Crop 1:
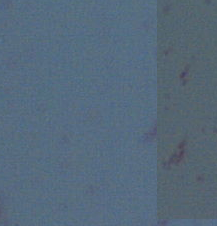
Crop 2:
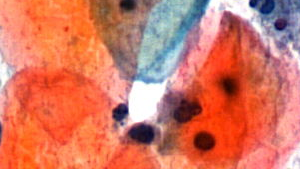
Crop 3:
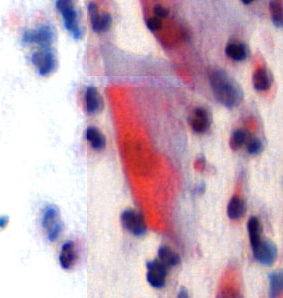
Papanicolaou-stained cervical smear.
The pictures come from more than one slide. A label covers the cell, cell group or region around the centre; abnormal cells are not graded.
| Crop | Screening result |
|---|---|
| 1 | not suitable for evaluation |
| 2 | normal, NILM |
| 3 | not suitable for evaluation |